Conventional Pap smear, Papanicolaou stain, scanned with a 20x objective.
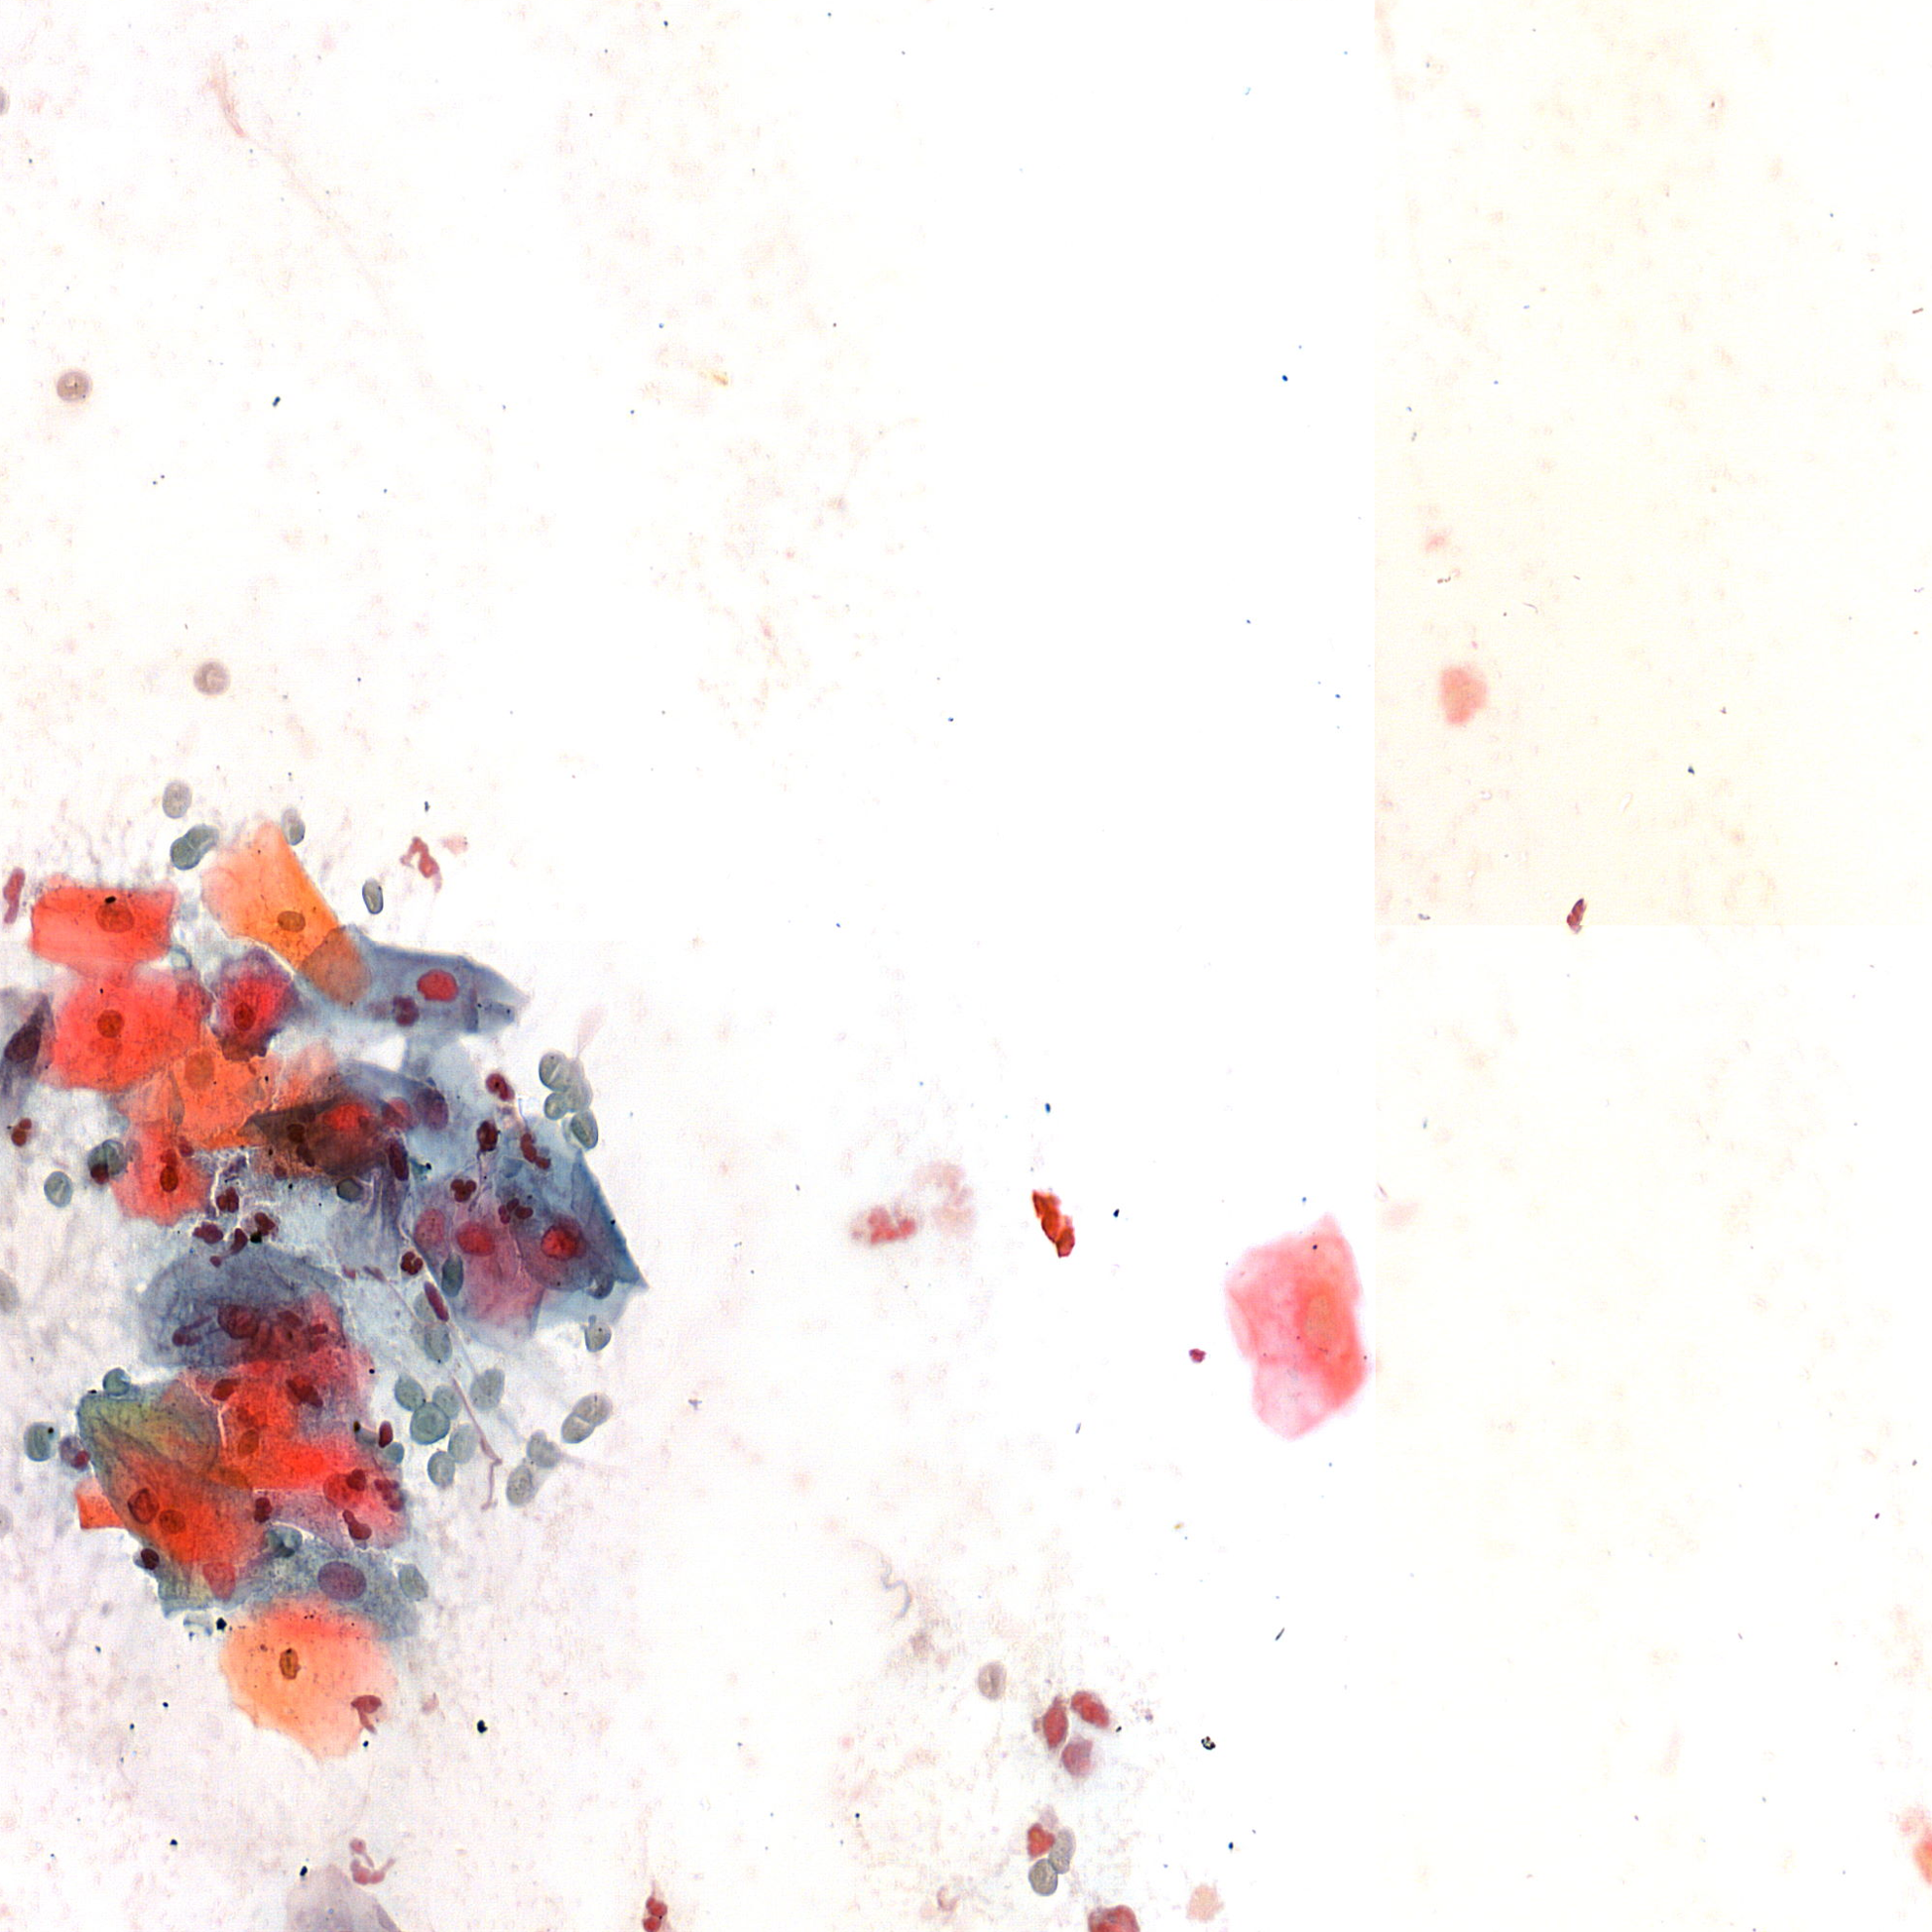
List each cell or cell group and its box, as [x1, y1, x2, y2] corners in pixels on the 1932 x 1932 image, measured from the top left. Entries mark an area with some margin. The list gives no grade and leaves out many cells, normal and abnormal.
Normal cells (NILM): [104, 736, 451, 1067]; [137, 1507, 474, 1829]